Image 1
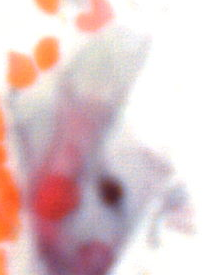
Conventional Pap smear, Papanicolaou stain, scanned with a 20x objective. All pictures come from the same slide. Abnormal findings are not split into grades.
Screening result: not interpretable
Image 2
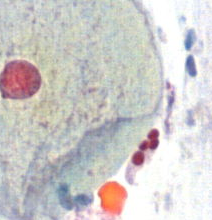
Screening result: not interpretable